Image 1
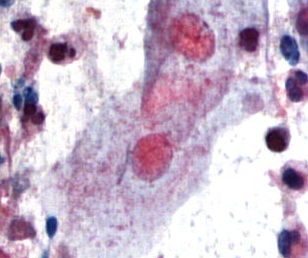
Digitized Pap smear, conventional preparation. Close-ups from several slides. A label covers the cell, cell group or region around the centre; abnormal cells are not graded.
Classified as epithelial cell abnormality.
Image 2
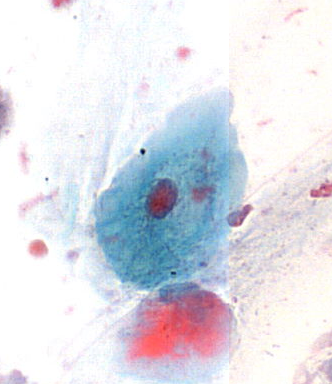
Interpretation: normal, NILM.
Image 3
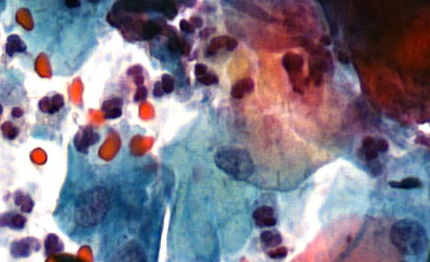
Interpretation: epithelial cell abnormality.
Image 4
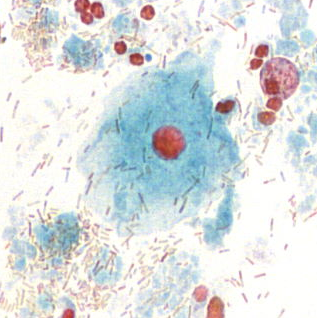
Normal, NILM.
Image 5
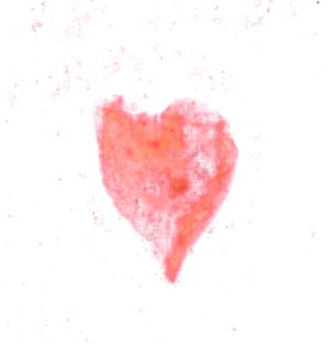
Classified as not interpretable.